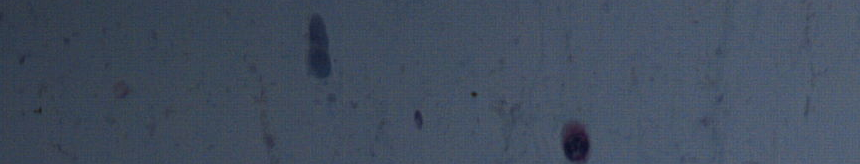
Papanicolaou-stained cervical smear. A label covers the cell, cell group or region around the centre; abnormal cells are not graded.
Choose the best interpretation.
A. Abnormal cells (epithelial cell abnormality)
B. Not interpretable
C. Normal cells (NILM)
B. Not interpretable